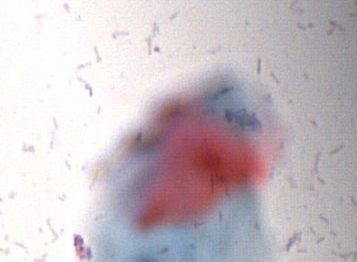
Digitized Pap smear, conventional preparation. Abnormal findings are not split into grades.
Seen here: unsuitable for assessment.